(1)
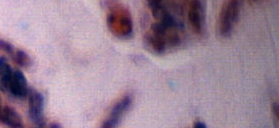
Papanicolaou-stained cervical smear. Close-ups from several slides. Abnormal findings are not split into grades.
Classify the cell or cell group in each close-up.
Read as not interpretable.
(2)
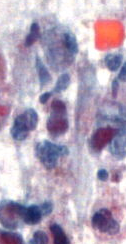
Seen here: not interpretable.
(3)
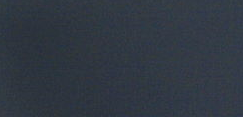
Classified as not interpretable.
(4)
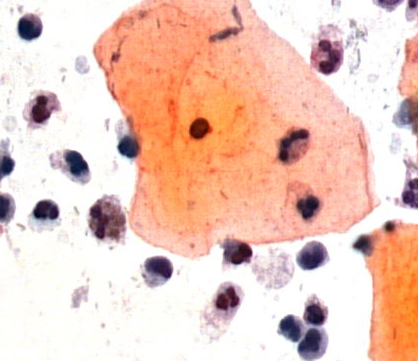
Normal, NILM.
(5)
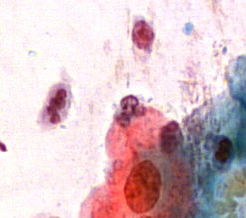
Read as epithelial cell abnormality.
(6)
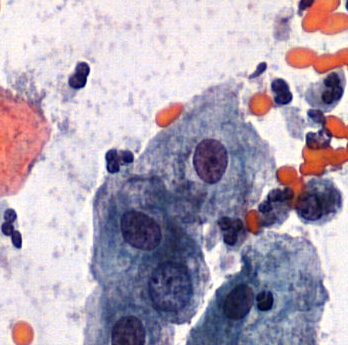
Classified as epithelial cell abnormality.